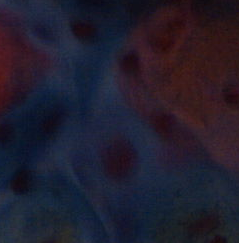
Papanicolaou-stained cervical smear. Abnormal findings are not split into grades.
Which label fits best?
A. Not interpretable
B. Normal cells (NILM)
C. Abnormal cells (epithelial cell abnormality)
A. Not interpretable